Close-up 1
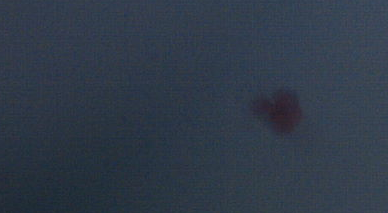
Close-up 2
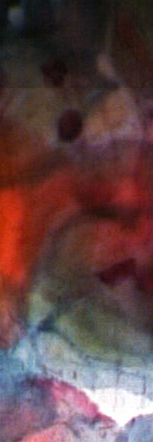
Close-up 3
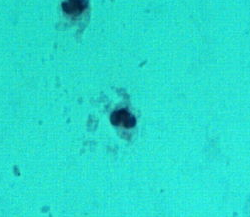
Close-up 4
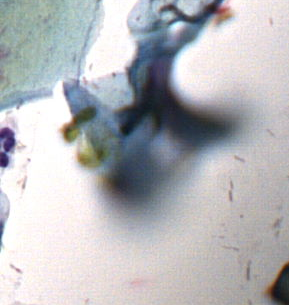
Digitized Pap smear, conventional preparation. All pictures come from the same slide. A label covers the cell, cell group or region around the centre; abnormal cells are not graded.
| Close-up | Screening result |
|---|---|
| 1 | not suitable for evaluation |
| 2 | not suitable for evaluation |
| 3 | not suitable for evaluation |
| 4 | not suitable for evaluation |